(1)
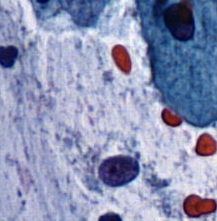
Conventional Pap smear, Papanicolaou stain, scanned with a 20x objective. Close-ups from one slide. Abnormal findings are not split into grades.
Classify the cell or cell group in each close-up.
Read as not suitable for evaluation.
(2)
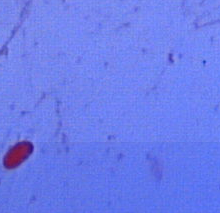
Read as not suitable for evaluation.
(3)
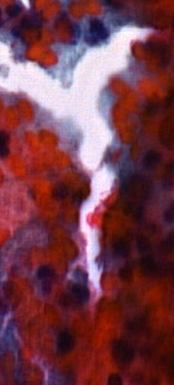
Interpretation: not suitable for evaluation.
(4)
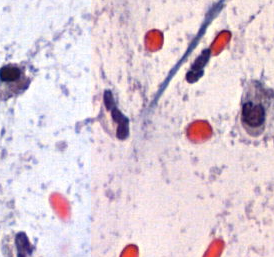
Read as not suitable for evaluation.